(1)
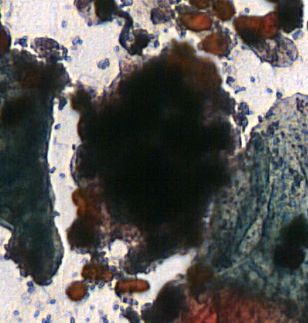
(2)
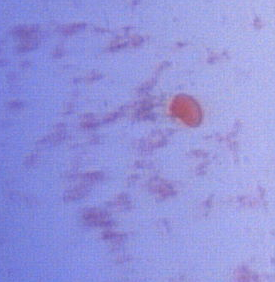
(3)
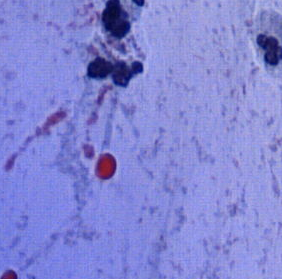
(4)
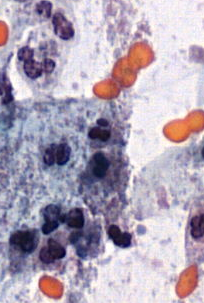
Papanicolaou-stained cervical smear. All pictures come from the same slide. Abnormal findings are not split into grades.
{"image_1": "not interpretable", "image_2": "not interpretable", "image_3": "not interpretable", "image_4": "not interpretable"}